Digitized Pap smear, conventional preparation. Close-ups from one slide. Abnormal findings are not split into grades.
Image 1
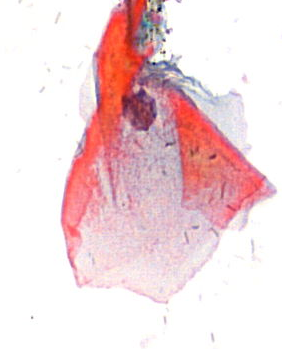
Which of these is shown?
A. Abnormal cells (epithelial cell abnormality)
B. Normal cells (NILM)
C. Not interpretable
B. Normal cells (NILM)
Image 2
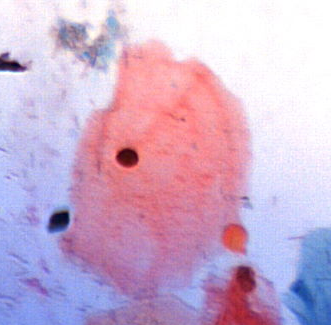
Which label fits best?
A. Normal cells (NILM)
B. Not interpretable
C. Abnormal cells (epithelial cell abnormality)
A. Normal cells (NILM)
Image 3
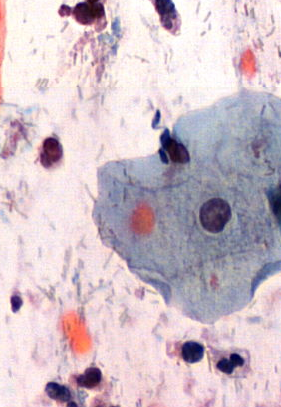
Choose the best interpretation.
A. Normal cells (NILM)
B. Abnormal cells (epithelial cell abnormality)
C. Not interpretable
A. Normal cells (NILM)